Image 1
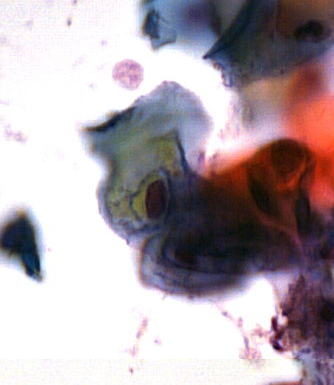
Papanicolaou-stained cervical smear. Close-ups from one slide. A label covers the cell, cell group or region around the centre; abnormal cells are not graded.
Read as unsuitable for assessment.
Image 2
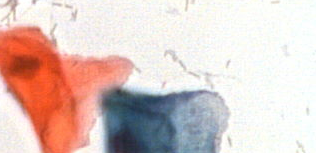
Interpretation: unsuitable for assessment.
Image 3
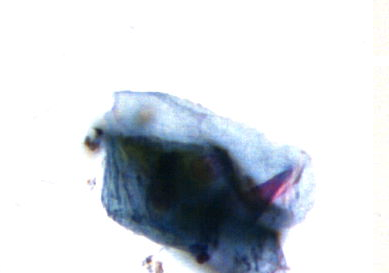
Unsuitable for assessment.
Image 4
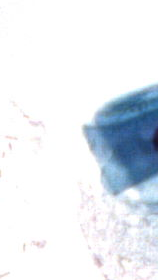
Read as unsuitable for assessment.
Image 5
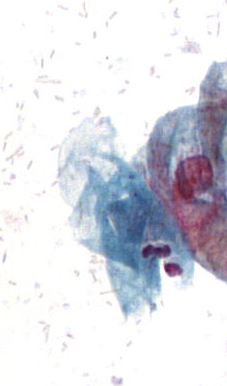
Read as abnormal epithelial cells.
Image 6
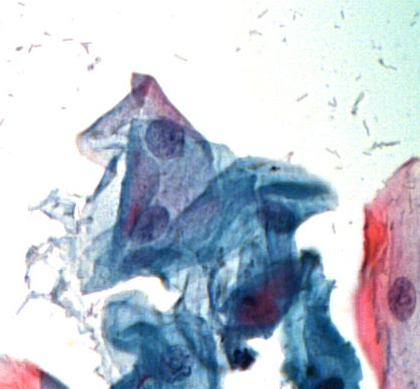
Interpretation: abnormal epithelial cells.
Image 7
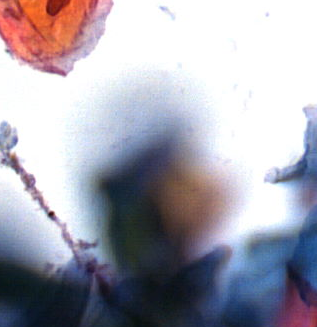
Classified as unsuitable for assessment.
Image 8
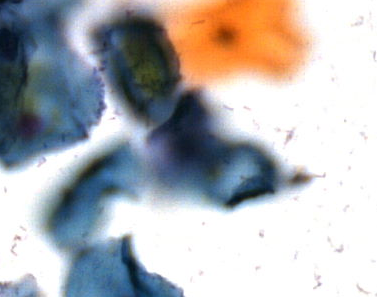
Classified as unsuitable for assessment.